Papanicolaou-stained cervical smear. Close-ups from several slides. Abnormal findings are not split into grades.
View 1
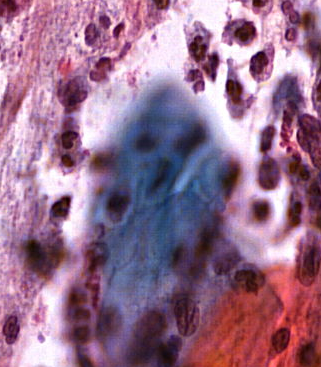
{"screening_result": "not interpretable"}
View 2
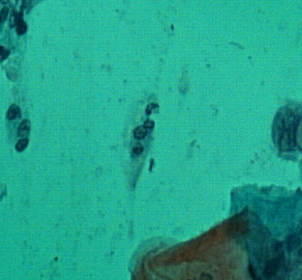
{"screening_result": "not interpretable"}
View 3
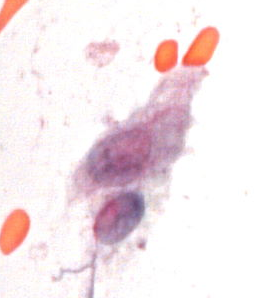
{"screening_result": "abnormal cells (epithelial cell abnormality)"}
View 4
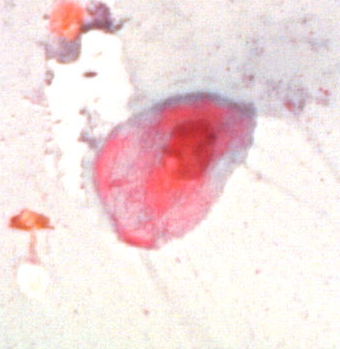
{"screening_result": "abnormal cells (epithelial cell abnormality)"}
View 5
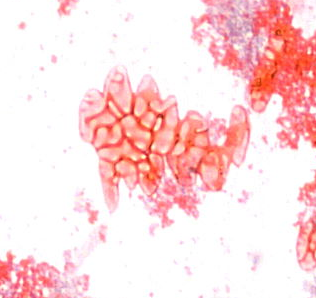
{"screening_result": "not interpretable"}